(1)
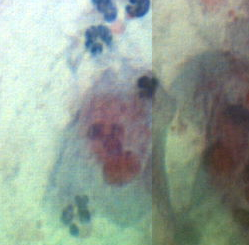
Digitized Pap smear, conventional preparation.
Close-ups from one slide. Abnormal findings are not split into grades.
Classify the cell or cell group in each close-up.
Read as not suitable for evaluation.
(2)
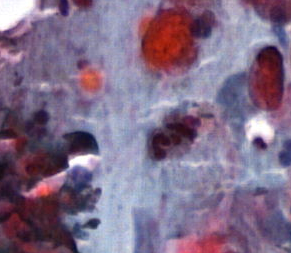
Not suitable for evaluation.